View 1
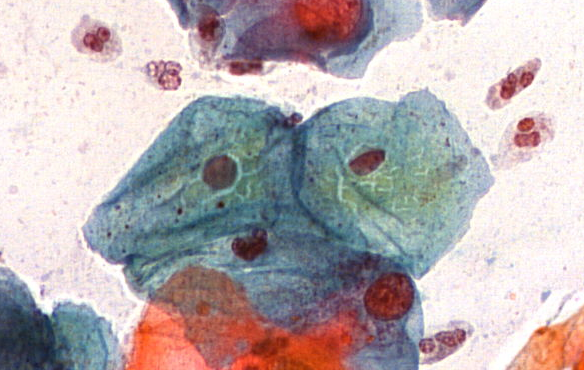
Digitized Pap smear, conventional preparation.
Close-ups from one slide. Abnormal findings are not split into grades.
Read as abnormal cells (epithelial cell abnormality).
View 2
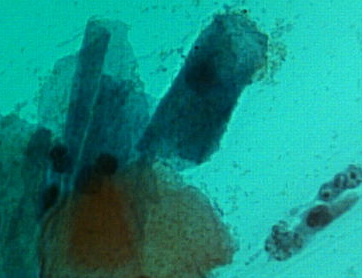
Interpretation: negative for intraepithelial lesion or malignancy (NILM).
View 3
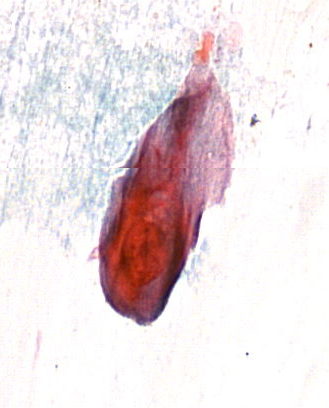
Read as abnormal cells (epithelial cell abnormality).
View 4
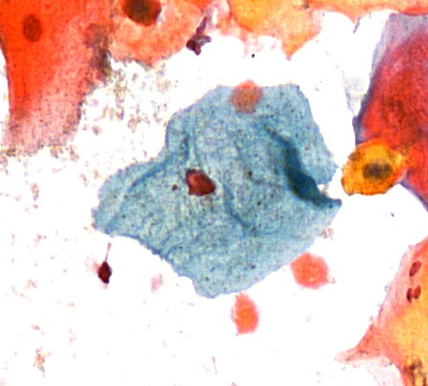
Read as negative for intraepithelial lesion or malignancy (NILM).
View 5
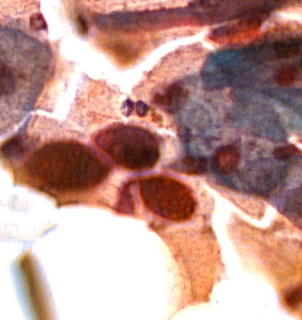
Abnormal cells (epithelial cell abnormality).